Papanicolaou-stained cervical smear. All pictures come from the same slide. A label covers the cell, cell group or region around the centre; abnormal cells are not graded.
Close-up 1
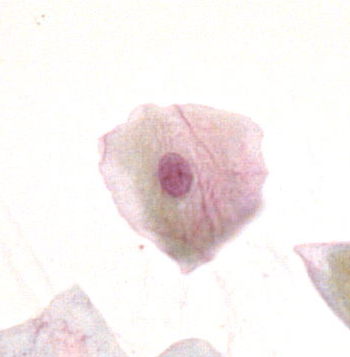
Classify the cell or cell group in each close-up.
Normal, NILM.
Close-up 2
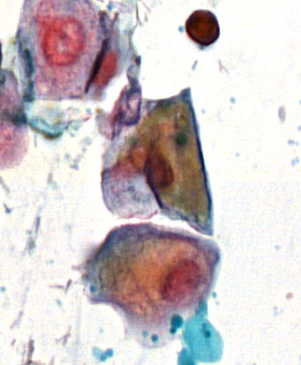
Interpretation: normal, NILM.